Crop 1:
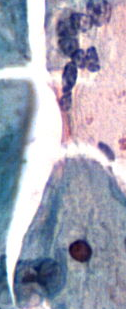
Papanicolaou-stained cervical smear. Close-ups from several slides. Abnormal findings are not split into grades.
Seen here: normal, NILM.
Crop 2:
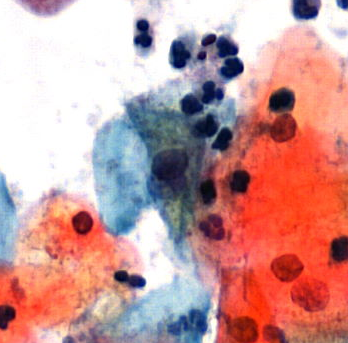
Read as normal, NILM.
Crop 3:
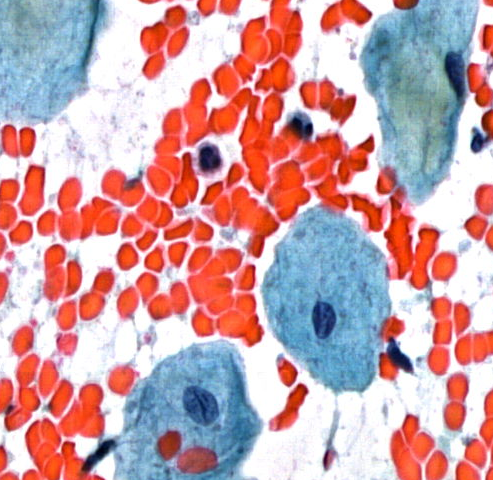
Interpretation: normal, NILM.
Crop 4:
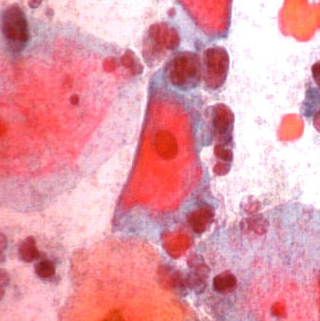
Classified as normal, NILM.
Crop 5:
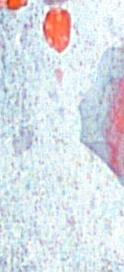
Not suitable for evaluation.
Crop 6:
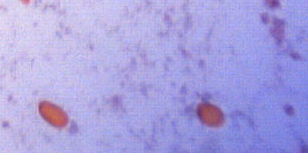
Classified as not suitable for evaluation.
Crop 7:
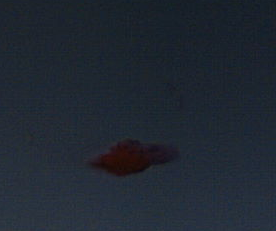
Seen here: not suitable for evaluation.
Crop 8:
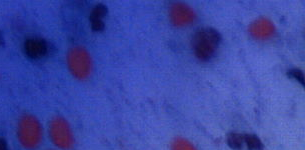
Seen here: not suitable for evaluation.